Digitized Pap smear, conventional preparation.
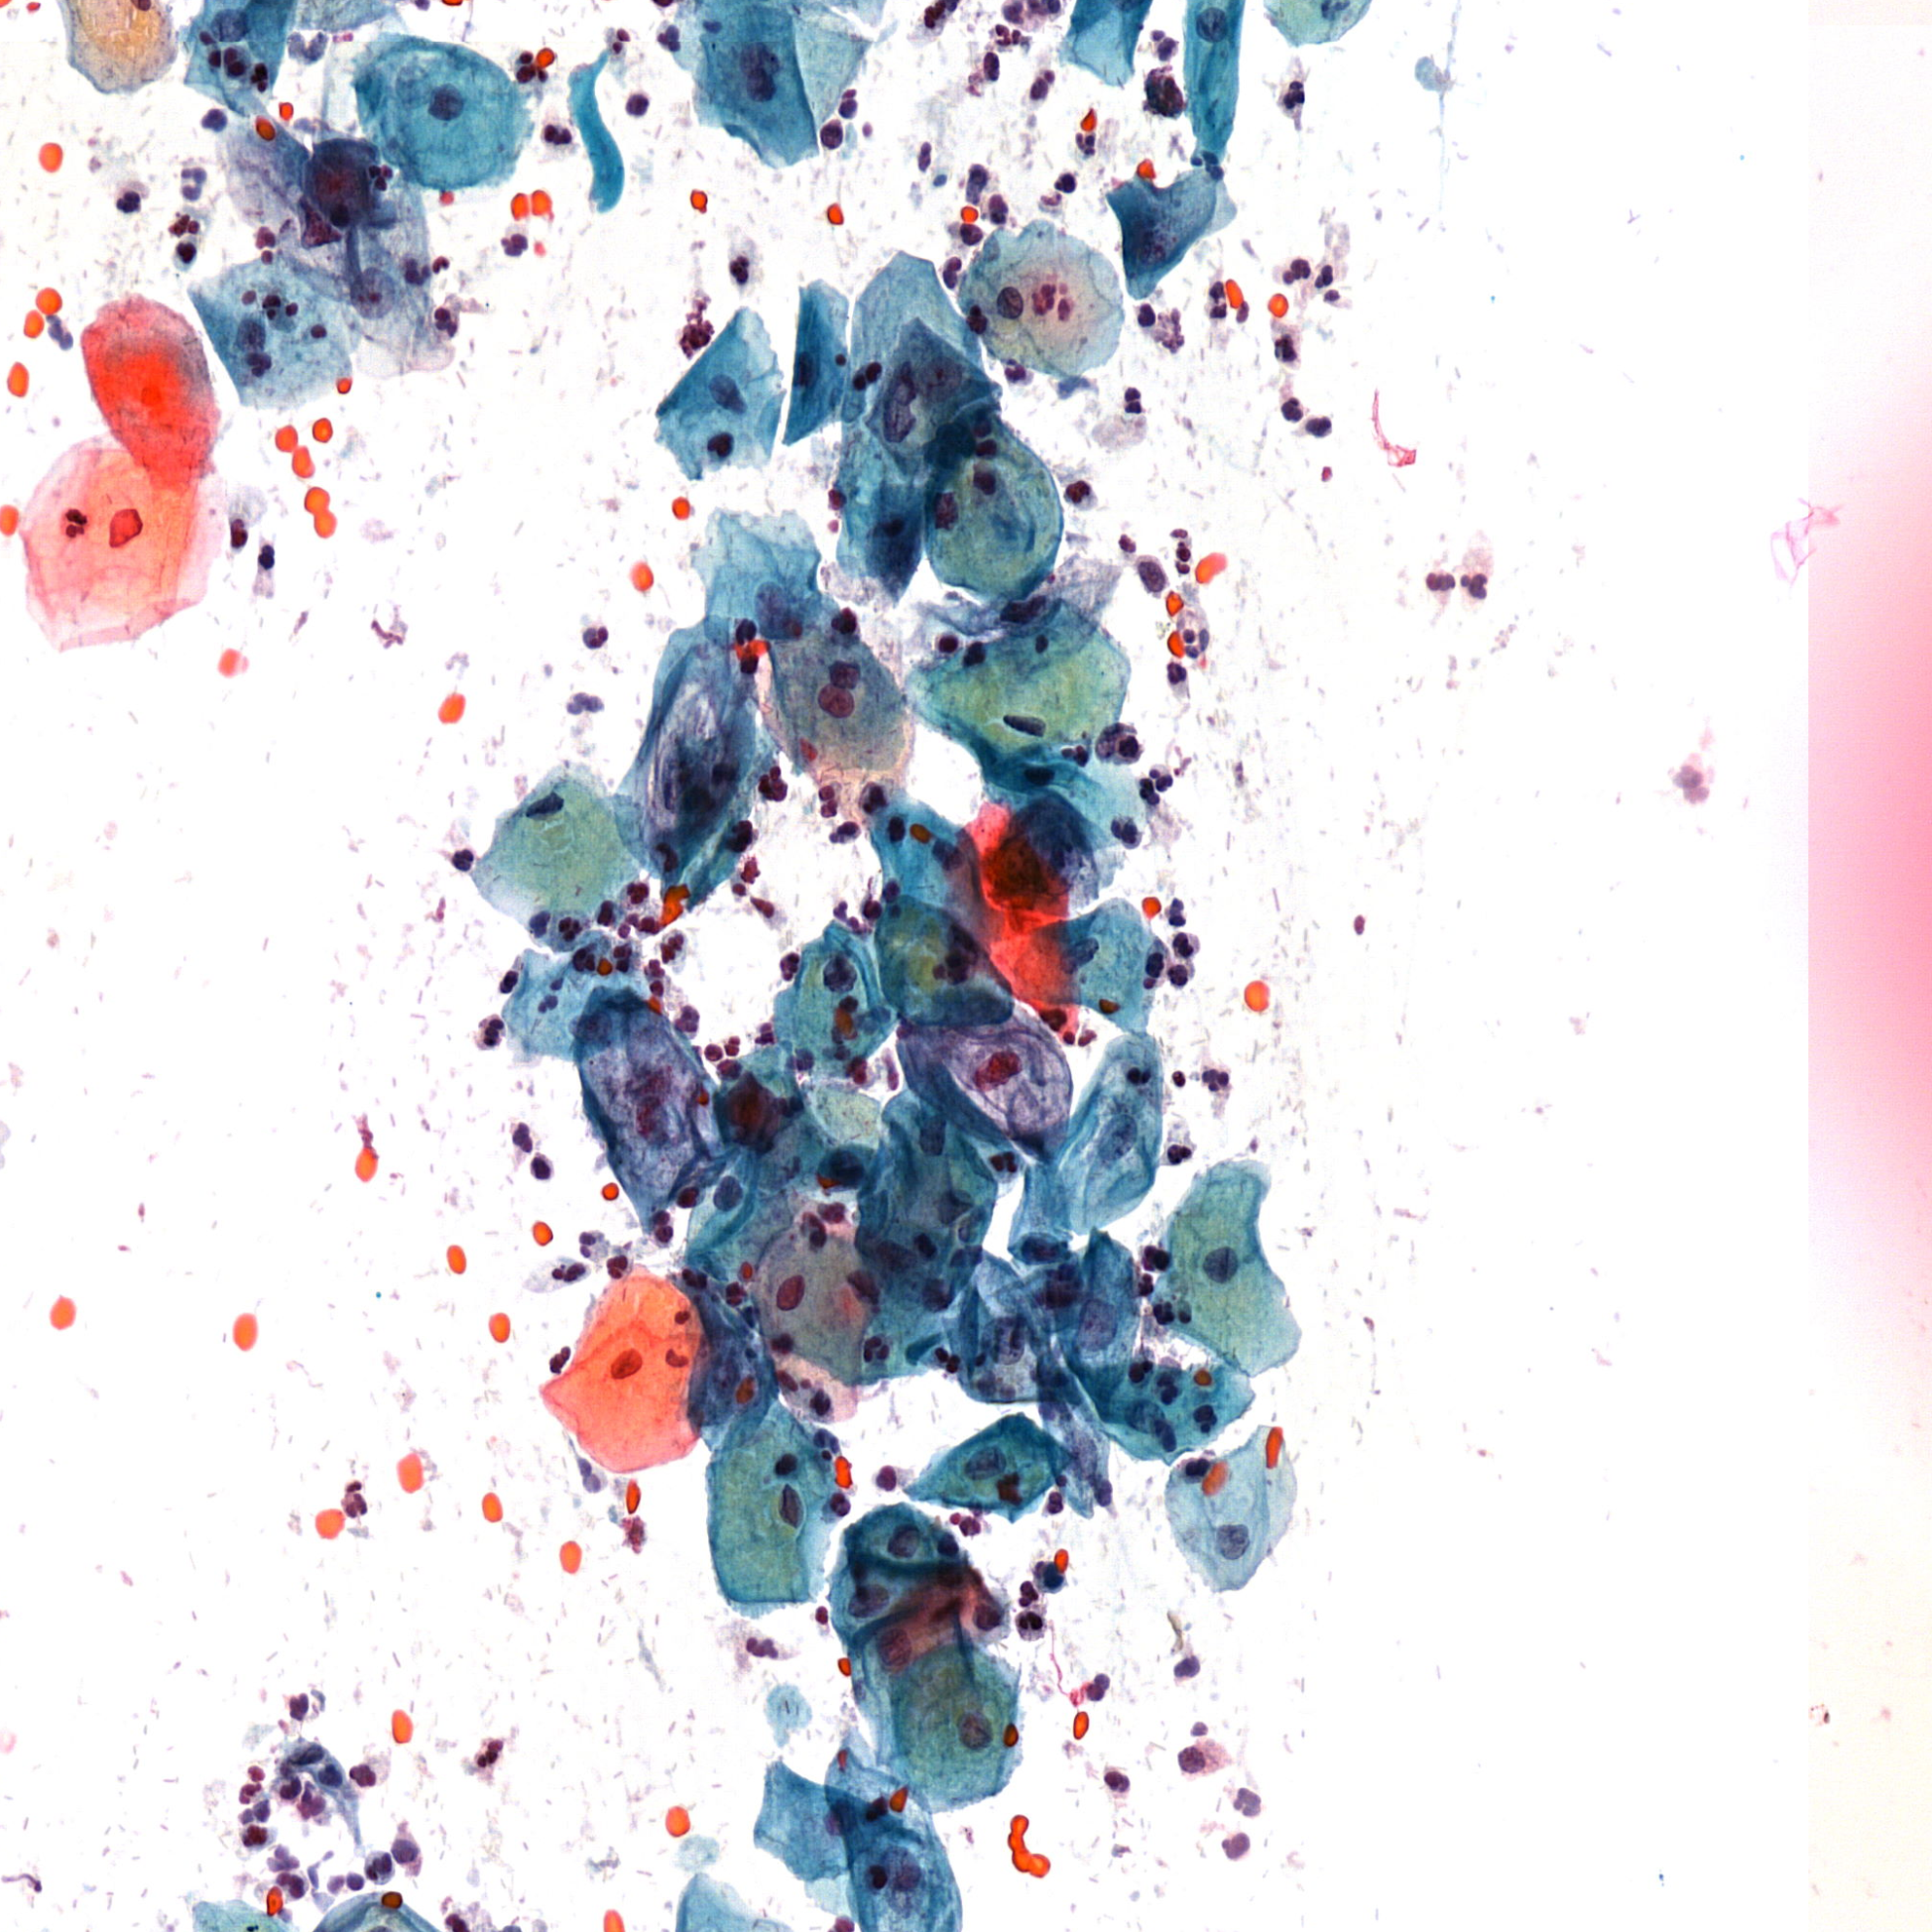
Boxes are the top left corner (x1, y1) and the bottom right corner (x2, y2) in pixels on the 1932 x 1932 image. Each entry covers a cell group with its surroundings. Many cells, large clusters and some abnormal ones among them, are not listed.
Abnormal cells (epithelial cell abnormality): x1=1184, y1=0, x2=1459, y2=129; x1=980, y1=0, x2=1232, y2=162; x1=957, y1=818, x2=1258, y2=1112; x1=832, y1=1338, x2=1190, y2=1605; x1=1076, y1=1358, x2=1389, y2=1676
Normal, NILM: x1=261, y1=0, x2=623, y2=284